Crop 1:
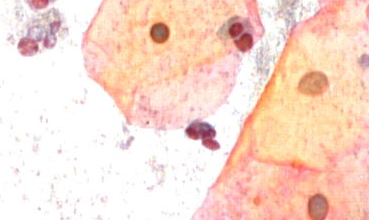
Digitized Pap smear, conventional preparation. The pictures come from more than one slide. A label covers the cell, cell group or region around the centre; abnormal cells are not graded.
Seen here: not suitable for evaluation.
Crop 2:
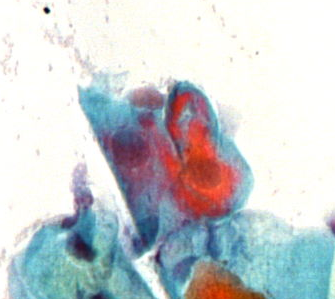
Read as normal, NILM.
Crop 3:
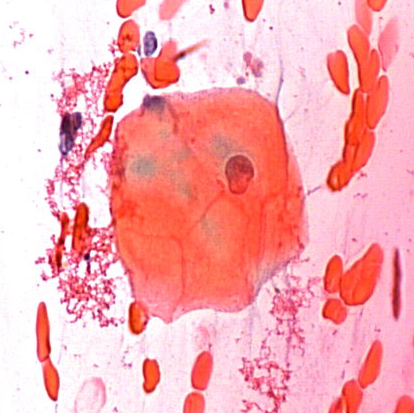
Seen here: normal, NILM.
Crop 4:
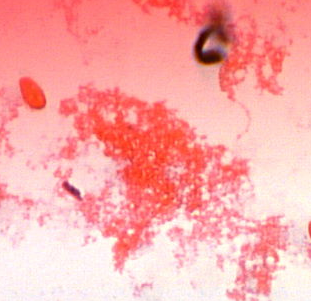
Seen here: not suitable for evaluation.
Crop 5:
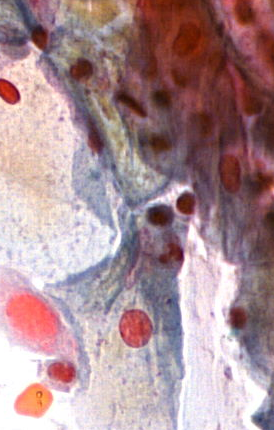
Seen here: normal, NILM.
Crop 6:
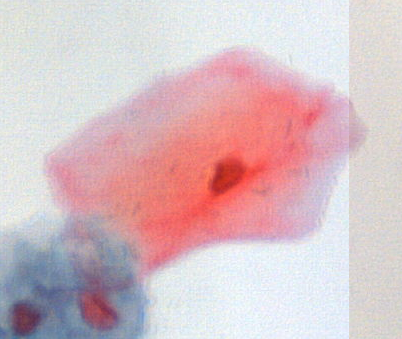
Seen here: normal, NILM.